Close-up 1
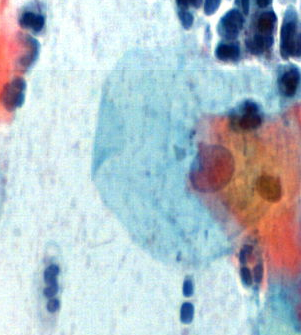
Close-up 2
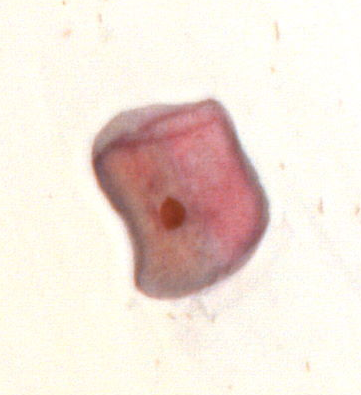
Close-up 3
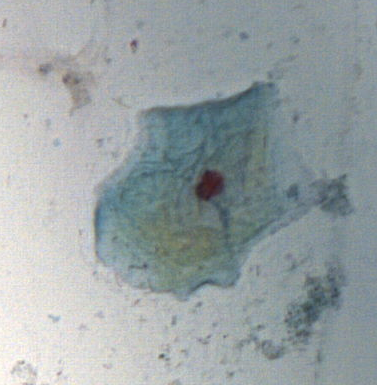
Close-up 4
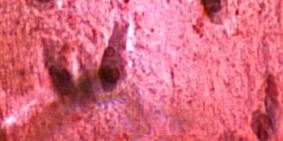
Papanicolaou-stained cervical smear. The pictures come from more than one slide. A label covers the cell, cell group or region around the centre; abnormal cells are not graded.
Close-up 1: negative for intraepithelial lesion or malignancy (NILM)
Close-up 2: negative for intraepithelial lesion or malignancy (NILM)
Close-up 3: negative for intraepithelial lesion or malignancy (NILM)
Close-up 4: not interpretable